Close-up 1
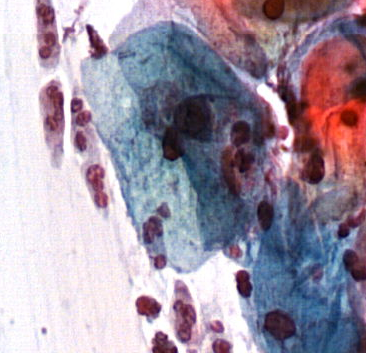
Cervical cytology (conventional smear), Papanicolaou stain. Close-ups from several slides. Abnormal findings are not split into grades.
Classified as normal cells (NILM).
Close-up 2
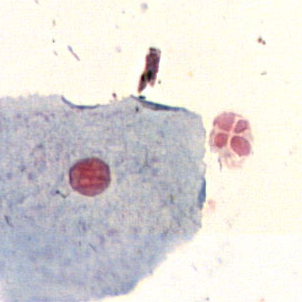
Classified as normal cells (NILM).
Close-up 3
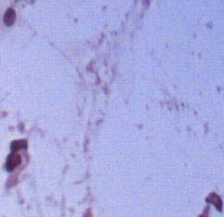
Not interpretable.
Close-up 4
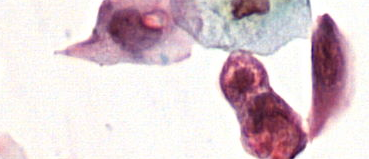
Read as abnormal epithelial cells.
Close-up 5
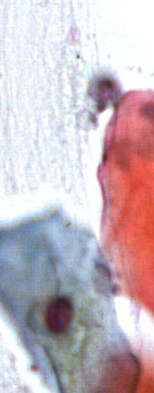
Interpretation: not interpretable.
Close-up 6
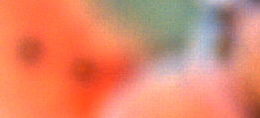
Interpretation: not interpretable.